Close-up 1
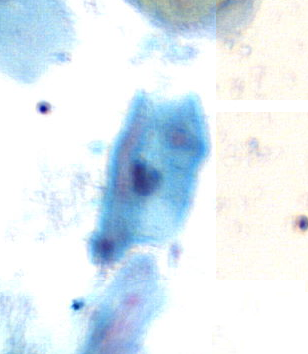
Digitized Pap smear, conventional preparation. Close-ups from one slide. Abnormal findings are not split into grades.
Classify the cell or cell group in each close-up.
Classified as unsuitable for assessment.
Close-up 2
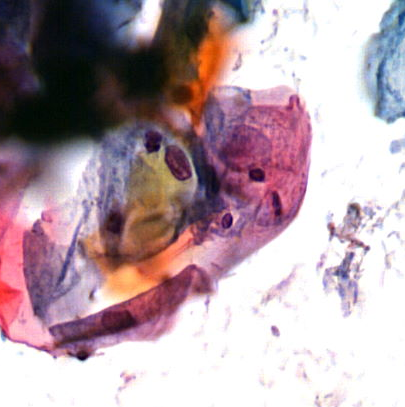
Epithelial cell abnormality.